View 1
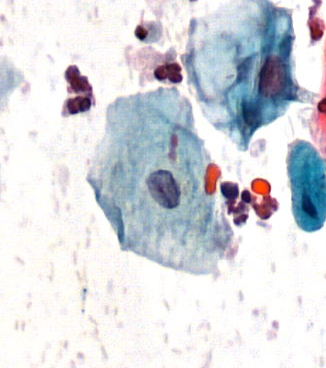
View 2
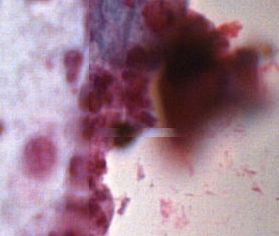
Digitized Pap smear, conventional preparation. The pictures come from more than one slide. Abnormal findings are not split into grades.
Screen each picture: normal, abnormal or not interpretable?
View 1: normal cells (NILM)
View 2: unsuitable for assessment